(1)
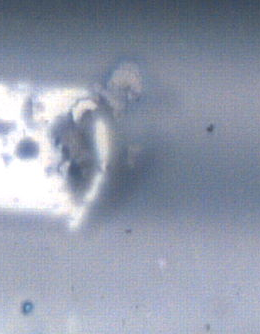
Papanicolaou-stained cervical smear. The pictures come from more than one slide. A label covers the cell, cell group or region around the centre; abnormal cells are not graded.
Read as not interpretable.
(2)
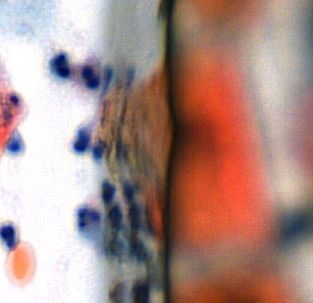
Classified as not interpretable.
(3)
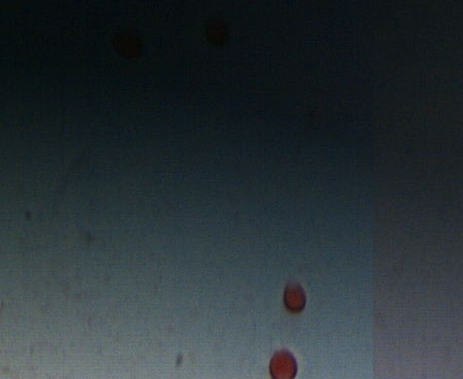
Classified as not interpretable.
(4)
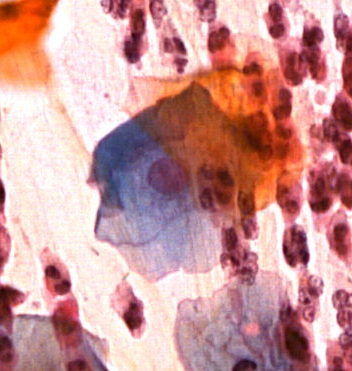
Classified as normal cells (NILM).
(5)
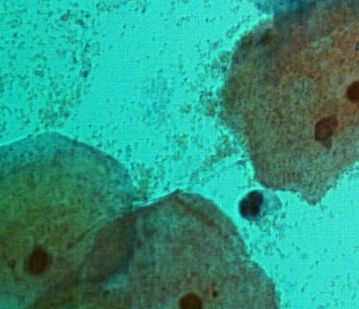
Classified as normal cells (NILM).